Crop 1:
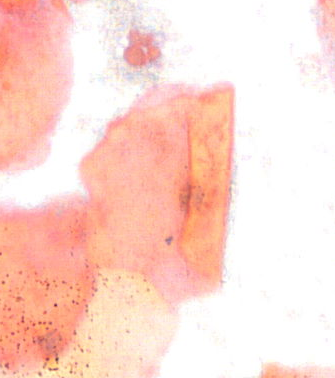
Papanicolaou-stained cervical smear.
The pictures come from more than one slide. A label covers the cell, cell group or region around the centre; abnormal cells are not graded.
{"screening_result": "not interpretable"}
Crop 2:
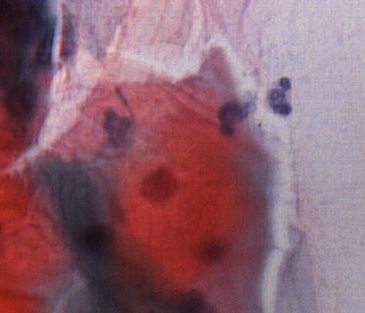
{"screening_result": "normal cells (NILM)"}
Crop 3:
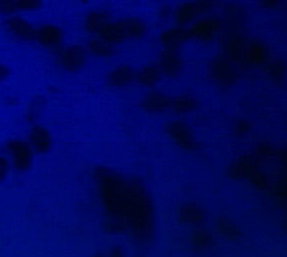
{"screening_result": "not interpretable"}
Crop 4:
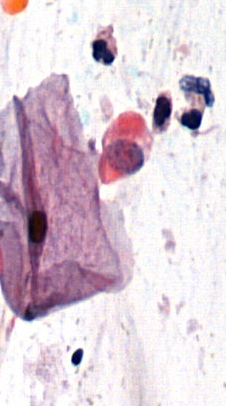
{"screening_result": "normal cells (NILM)"}
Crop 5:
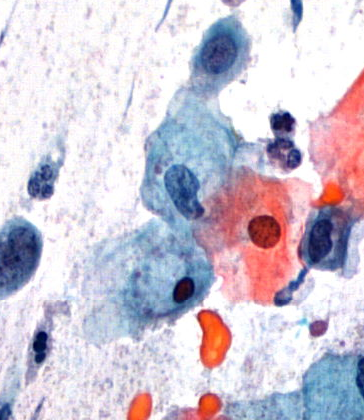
{"screening_result": "abnormal cells (epithelial cell abnormality)"}